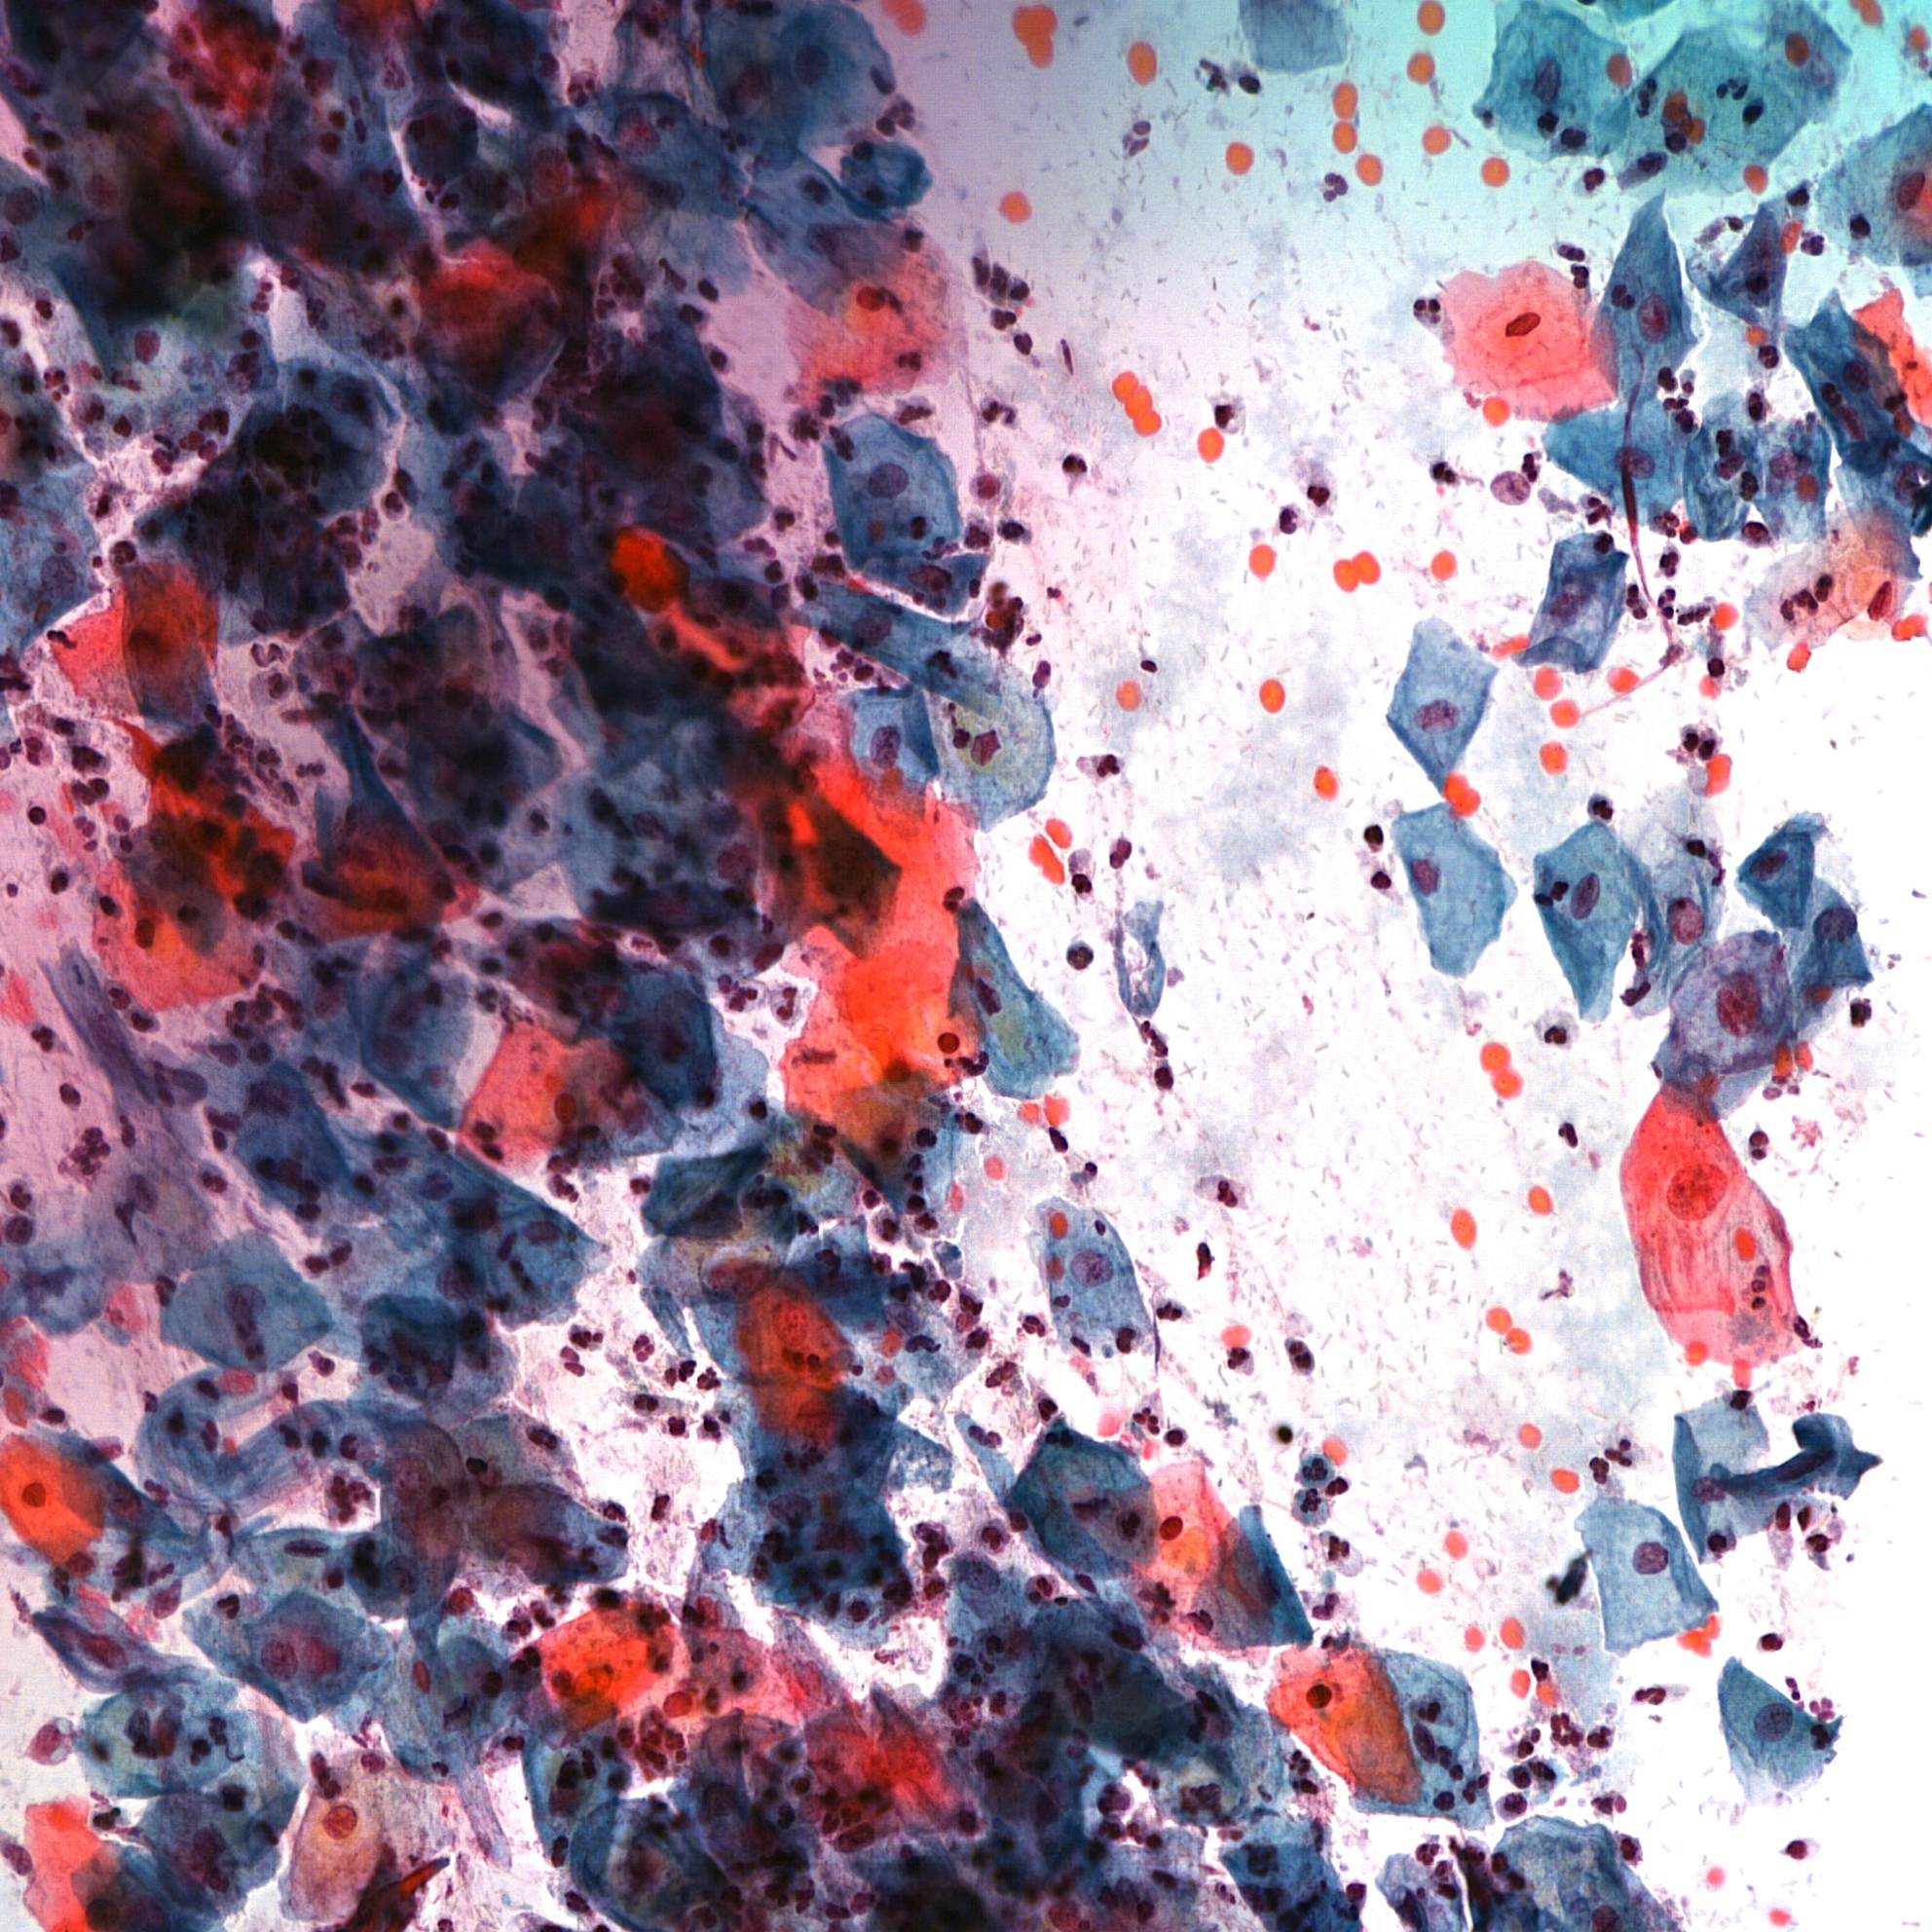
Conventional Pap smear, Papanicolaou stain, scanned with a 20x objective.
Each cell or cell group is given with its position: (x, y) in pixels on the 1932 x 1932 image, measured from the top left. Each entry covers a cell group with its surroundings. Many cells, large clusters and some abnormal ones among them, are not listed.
- (1550, 627): normal cells (NILM)
- (1440, 699): normal cells (NILM)
- (953, 724): normal cells (NILM)
- (1449, 891): normal cells (NILM)
- (1008, 998): normal cells (NILM)
- (882, 1143): normal cells (NILM)
- (1728, 1275): abnormal cells (epithelial cell abnormality)
- (1096, 1278): normal cells (NILM)
- (1747, 1467): normal cells (NILM)
- (1096, 1507): normal cells (NILM)
- (1649, 1570): normal cells (NILM)
- (1247, 1583): normal cells (NILM)
- (270, 1644): normal cells (NILM)
- (1781, 1728): normal cells (NILM)
- (1411, 1733): normal cells (NILM)
- (382, 1884): normal cells (NILM)